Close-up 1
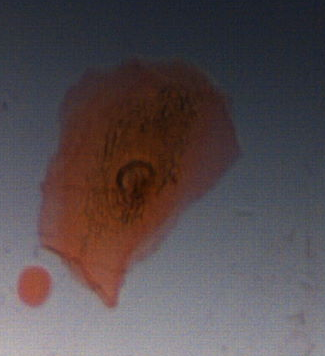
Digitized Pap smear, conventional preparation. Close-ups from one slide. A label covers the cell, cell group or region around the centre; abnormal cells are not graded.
Screening result: normal cells (NILM)
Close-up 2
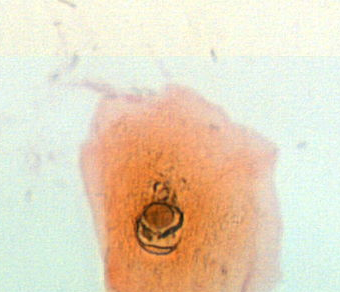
Screening result: normal cells (NILM)
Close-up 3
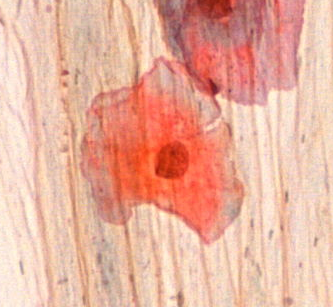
Screening result: normal cells (NILM)
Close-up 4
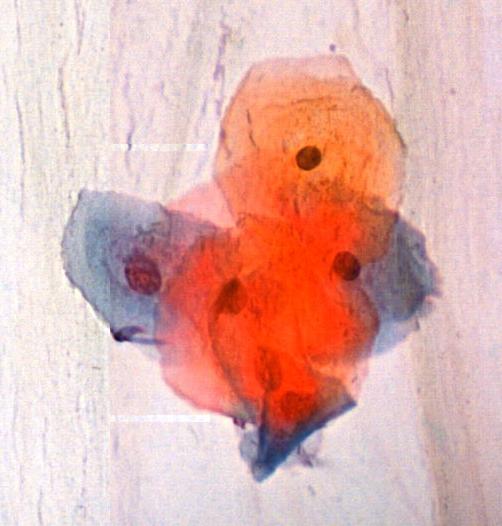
Screening result: normal cells (NILM)